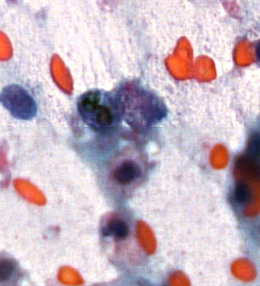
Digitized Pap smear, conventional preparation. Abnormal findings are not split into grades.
{"screening_result": "abnormal cells (epithelial cell abnormality)"}